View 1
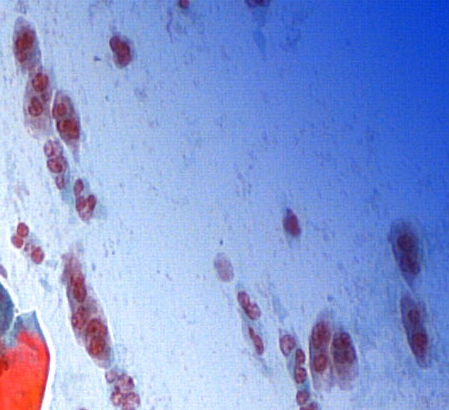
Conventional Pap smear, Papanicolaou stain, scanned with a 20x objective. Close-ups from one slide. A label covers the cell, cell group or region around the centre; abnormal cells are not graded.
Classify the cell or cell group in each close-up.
Unsuitable for assessment.
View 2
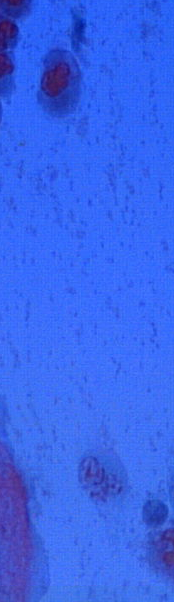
Seen here: unsuitable for assessment.
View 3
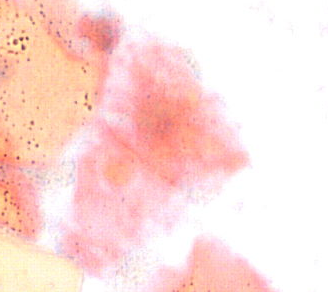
Seen here: unsuitable for assessment.
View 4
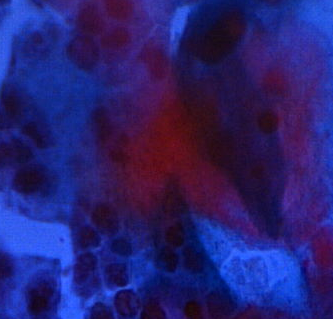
Interpretation: unsuitable for assessment.
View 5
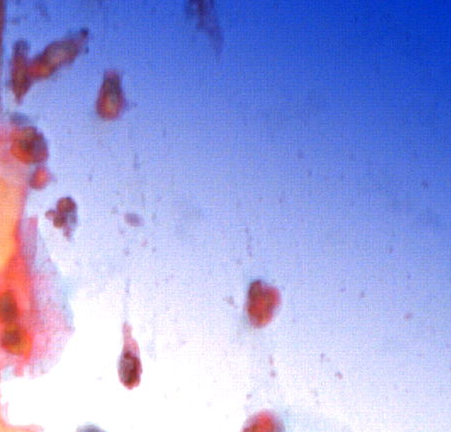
Read as unsuitable for assessment.
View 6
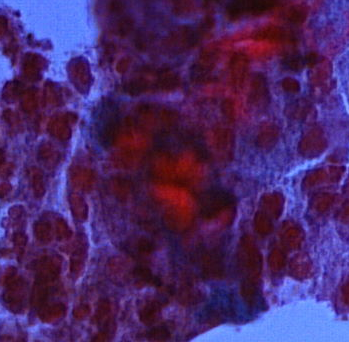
Read as unsuitable for assessment.
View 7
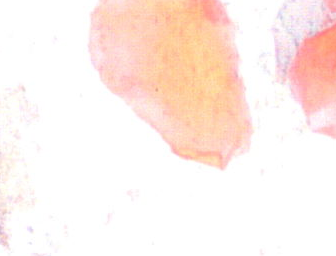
Interpretation: unsuitable for assessment.
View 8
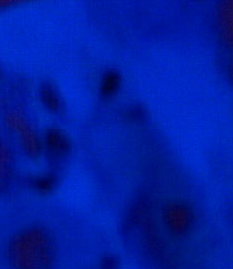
Interpretation: unsuitable for assessment.